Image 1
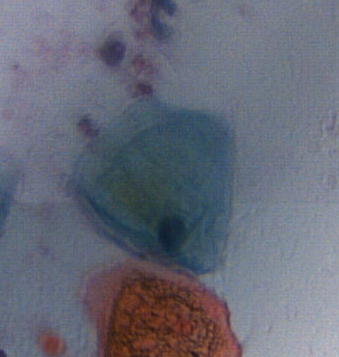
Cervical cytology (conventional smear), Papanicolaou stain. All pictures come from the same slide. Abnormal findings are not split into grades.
Screening result: normal cells (NILM)
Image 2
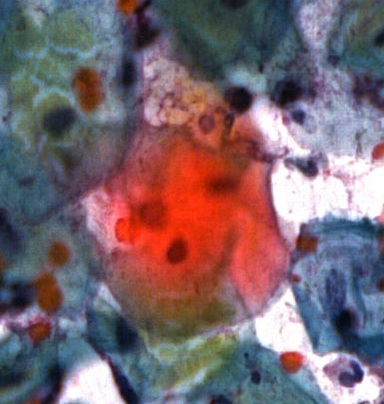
Screening result: normal cells (NILM)
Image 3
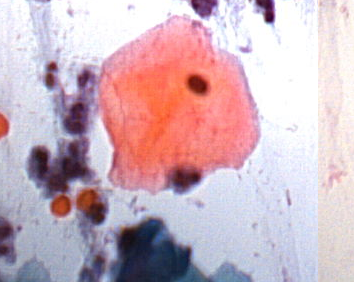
Screening result: normal cells (NILM)
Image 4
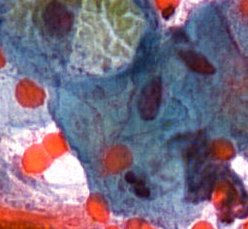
Screening result: normal cells (NILM)
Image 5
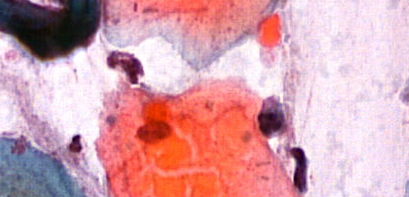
Screening result: normal cells (NILM)
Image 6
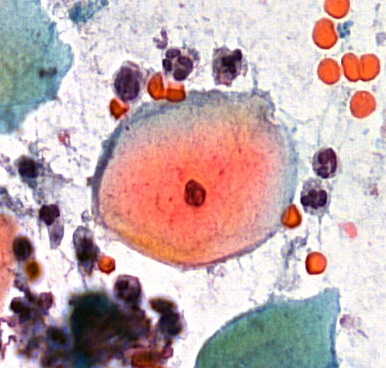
Screening result: normal cells (NILM)
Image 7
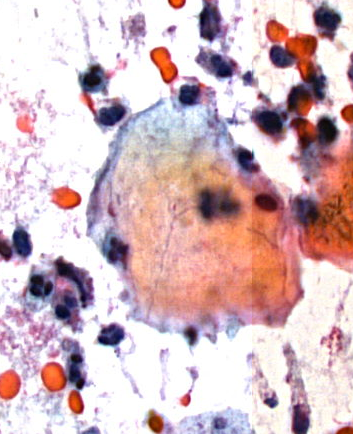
Screening result: normal cells (NILM)
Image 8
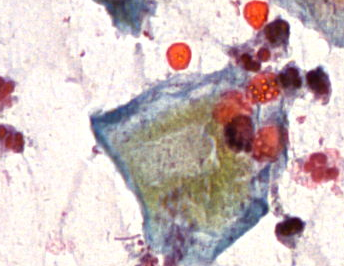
Screening result: normal cells (NILM)